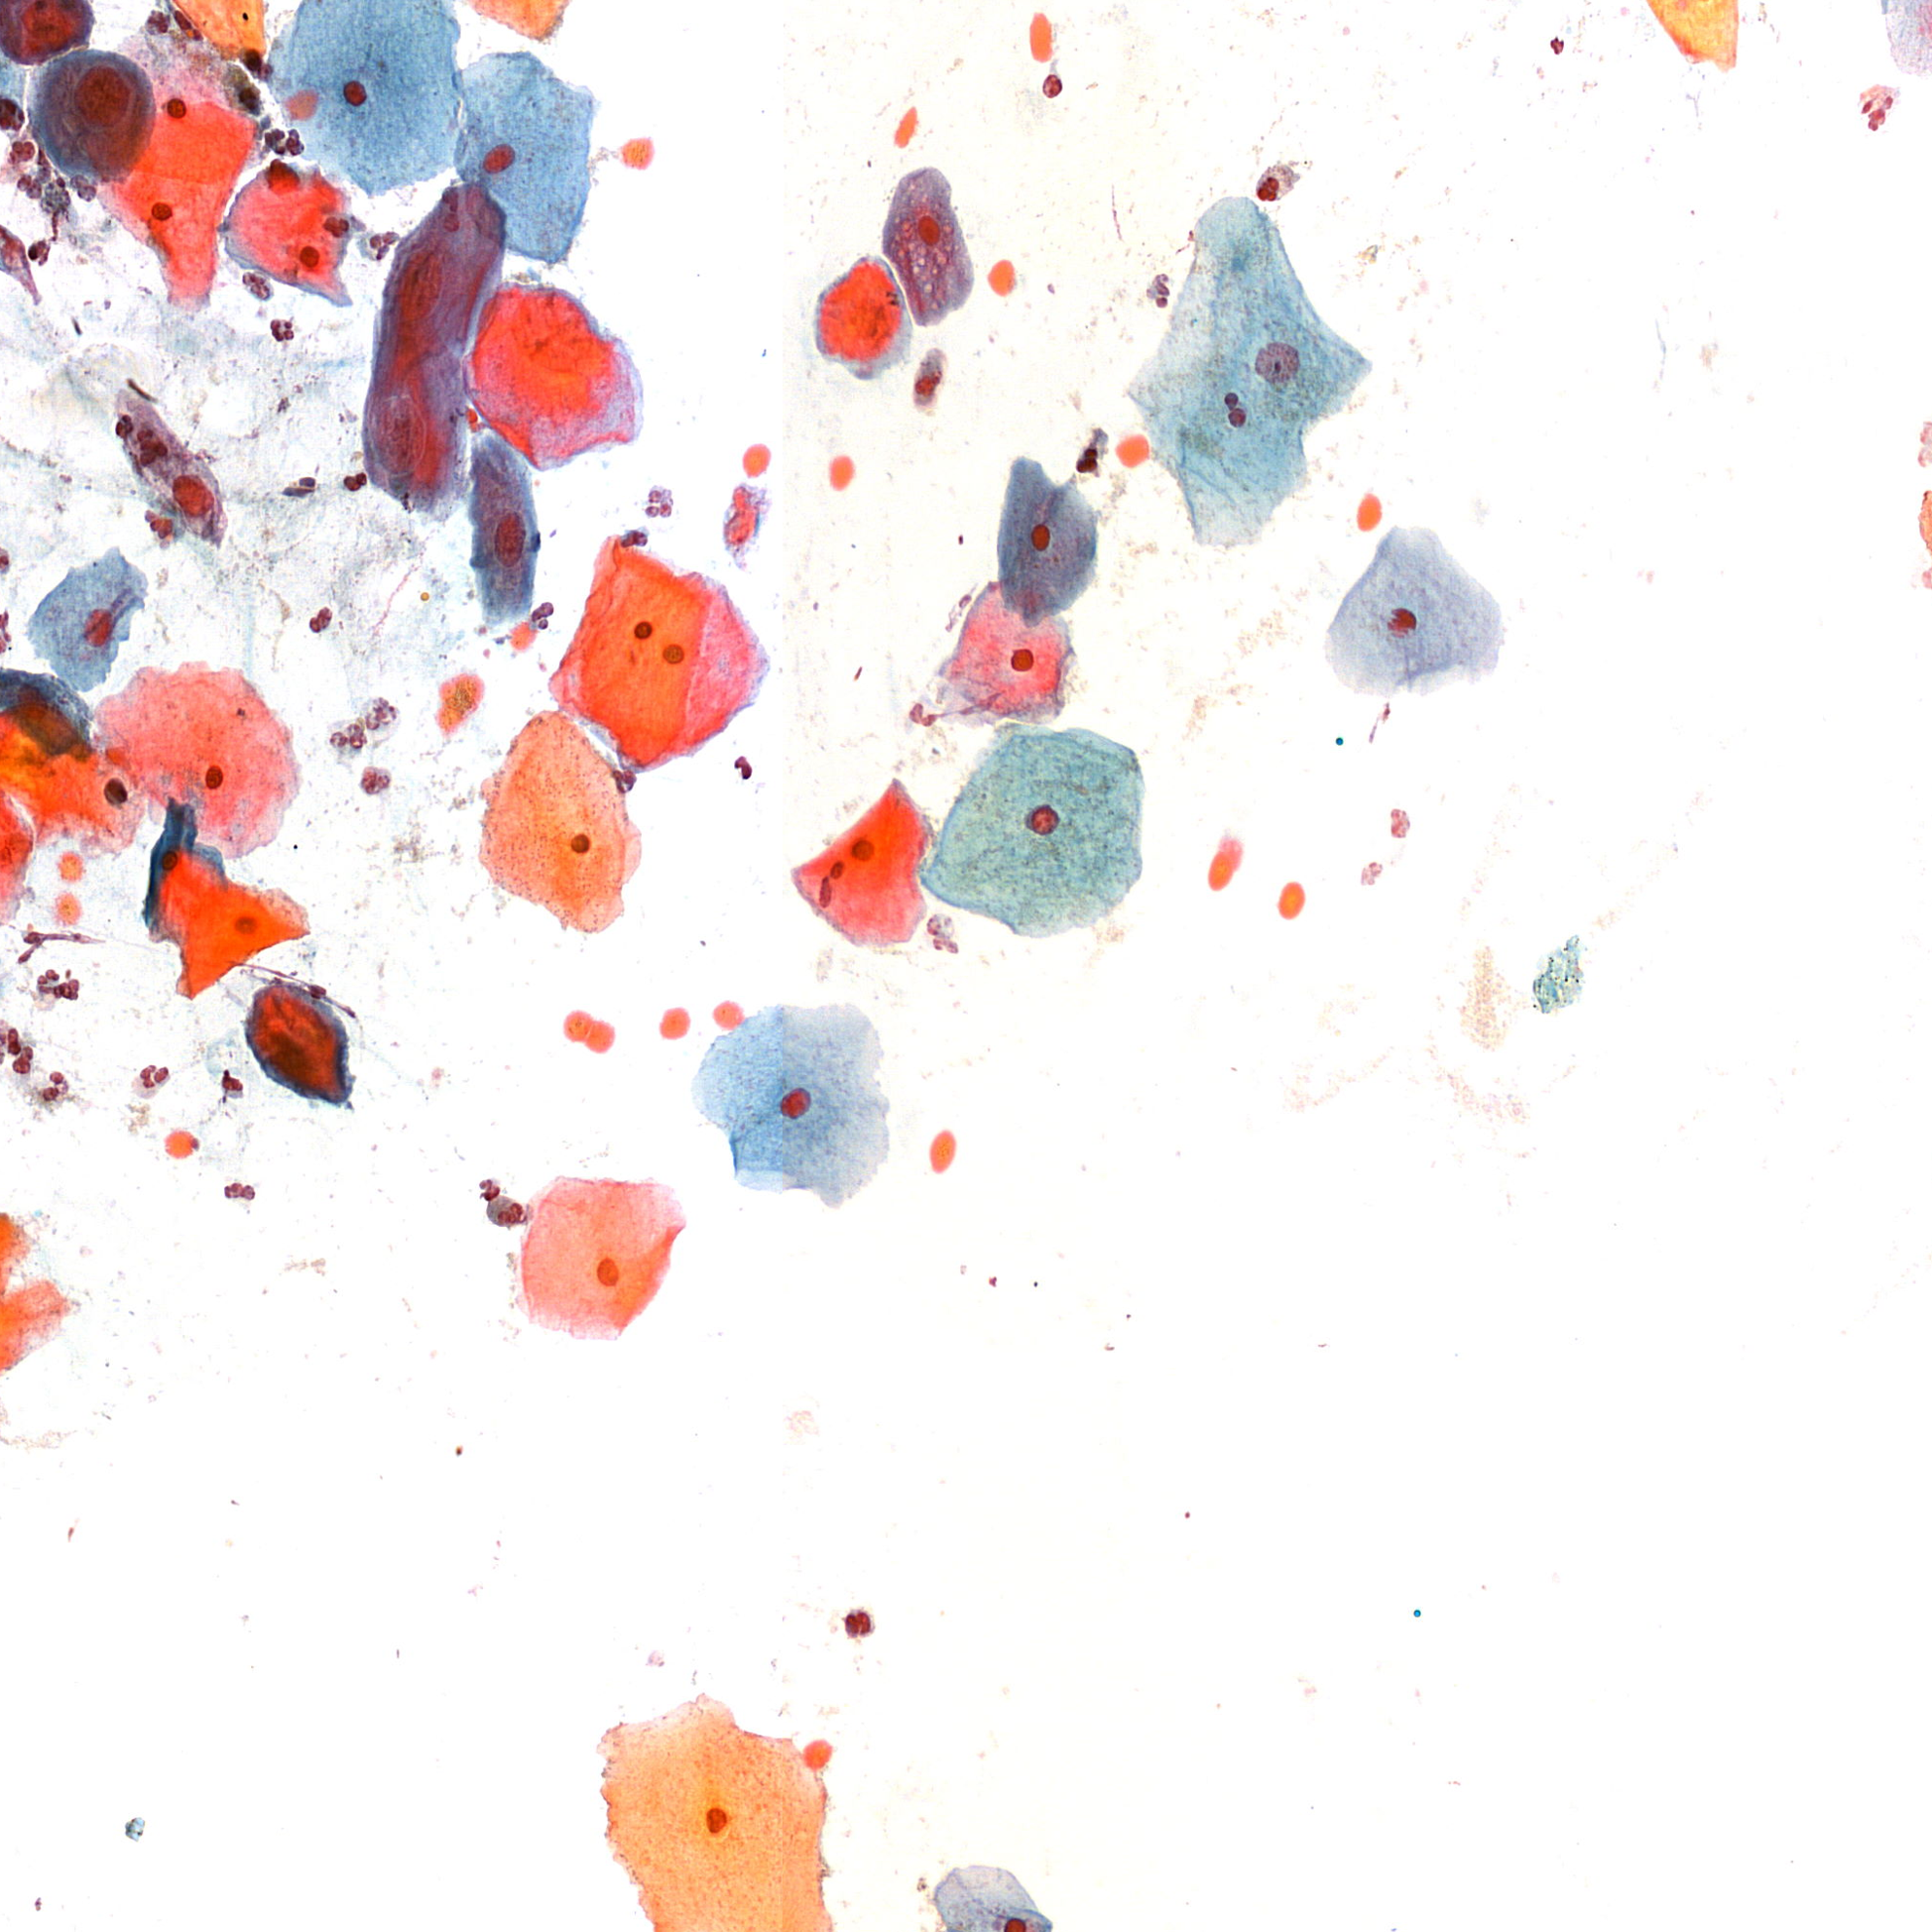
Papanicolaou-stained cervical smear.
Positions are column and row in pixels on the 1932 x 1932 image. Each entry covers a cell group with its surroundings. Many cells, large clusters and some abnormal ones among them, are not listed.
1. Abnormal epithelial cells: column 501, row 405
2. Normal, NILM: column 1430, row 602
3. Normal, NILM: column 1059, row 828
4. Normal, NILM: column 872, row 870
5. Normal, NILM: column 783, row 1100
6. Normal, NILM: column 597, row 1256
7. Normal, NILM: column 714, row 1785